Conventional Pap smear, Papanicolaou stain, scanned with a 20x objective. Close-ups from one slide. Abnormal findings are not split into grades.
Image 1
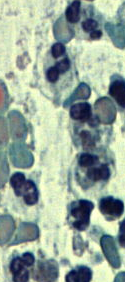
{"screening_result": "not interpretable"}
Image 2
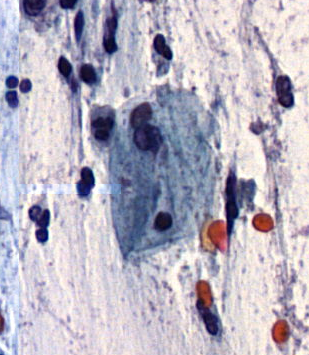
{"screening_result": "normal cells (NILM)"}